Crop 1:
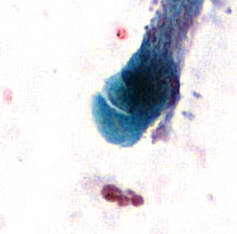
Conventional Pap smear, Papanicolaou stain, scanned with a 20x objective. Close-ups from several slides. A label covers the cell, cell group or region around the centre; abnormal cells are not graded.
Read as unsuitable for assessment.
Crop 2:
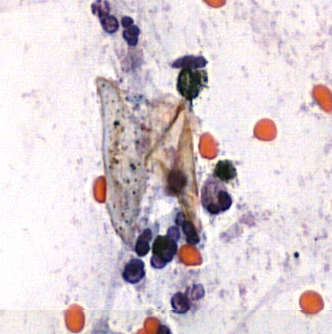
Interpretation: unsuitable for assessment.
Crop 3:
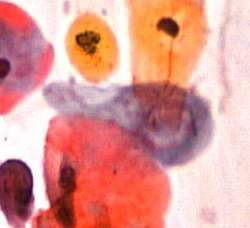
No epithelial abnormality (NILM).
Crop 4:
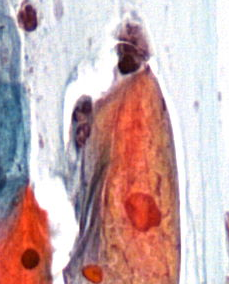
No epithelial abnormality (NILM).